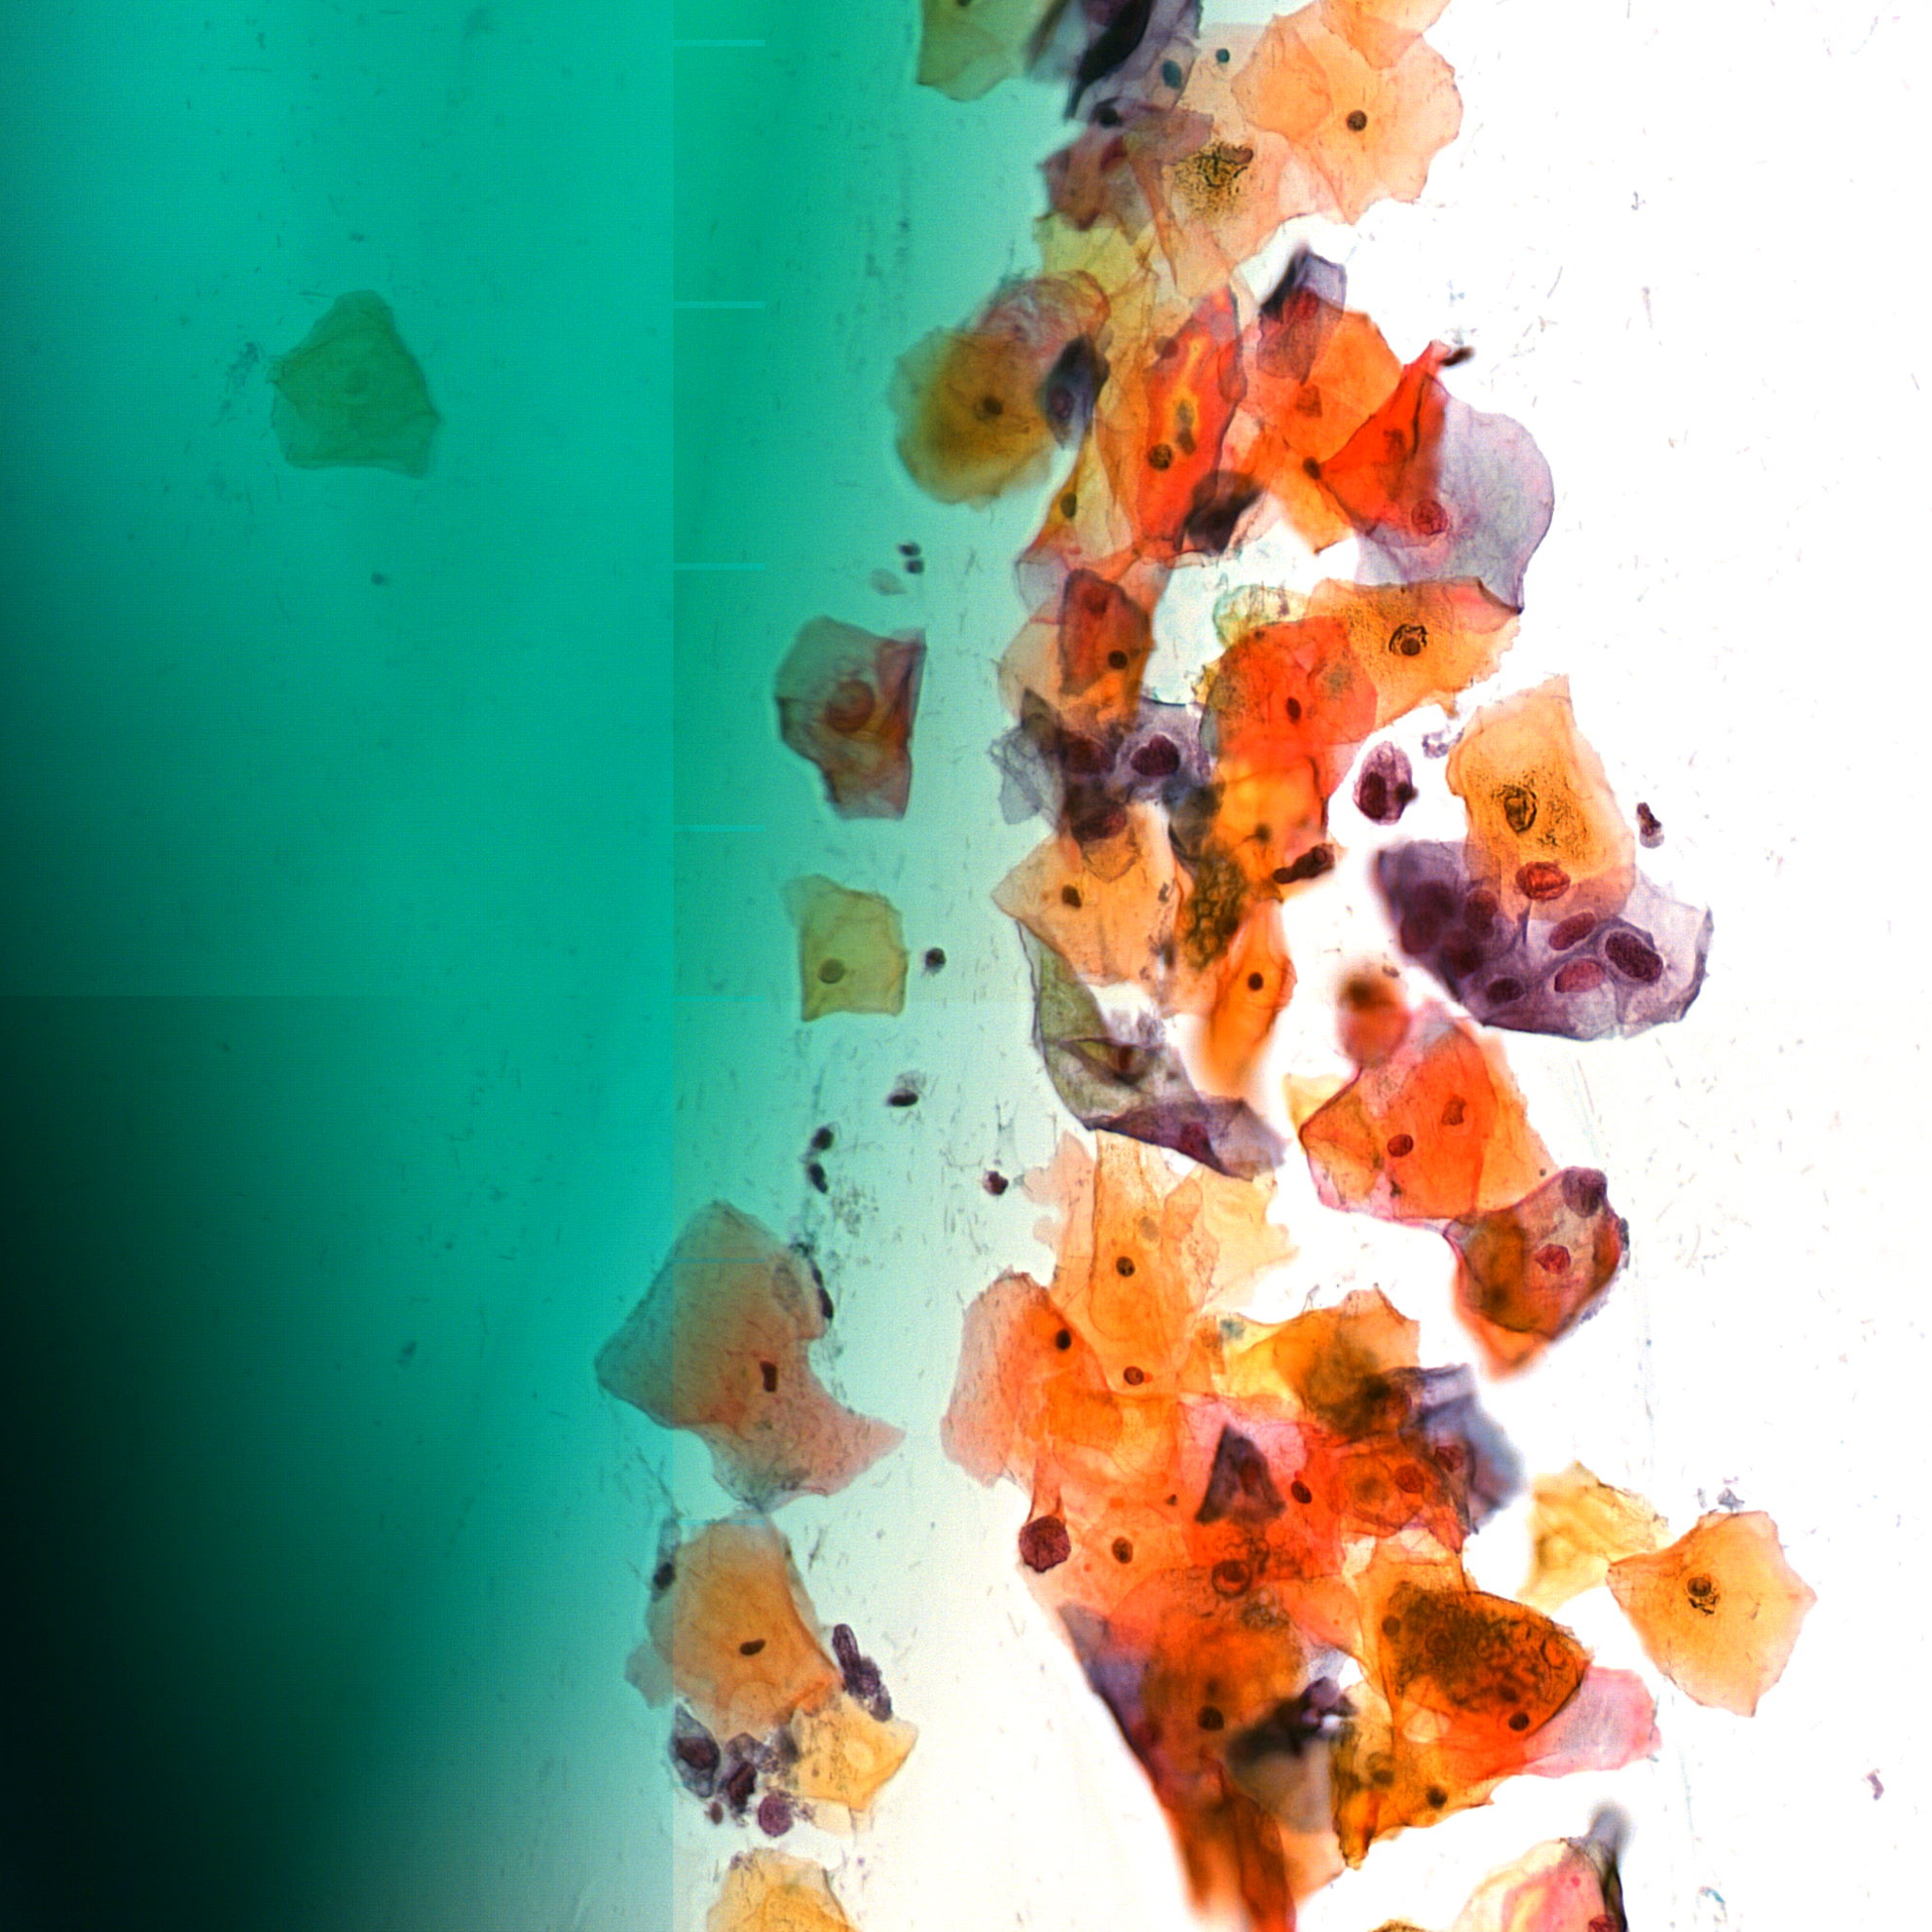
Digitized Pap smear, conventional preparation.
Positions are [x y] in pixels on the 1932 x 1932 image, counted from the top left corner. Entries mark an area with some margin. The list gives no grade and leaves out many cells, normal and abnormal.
Normal cells (NILM) at [1465 512]
Epithelial cell abnormality at [1538 941]
Normal cells (NILM) at [1156 1074]
Normal cells (NILM) at [1578 1244]
Normal cells (NILM) at [1460 1447]
Normal cells (NILM) at [609 1871]